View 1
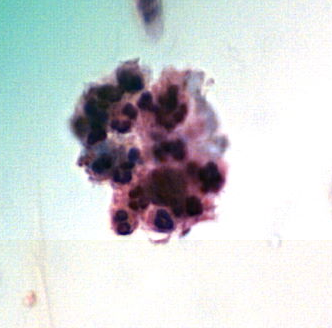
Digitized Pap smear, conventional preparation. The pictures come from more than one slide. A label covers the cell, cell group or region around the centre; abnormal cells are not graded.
Screening result: unsuitable for assessment
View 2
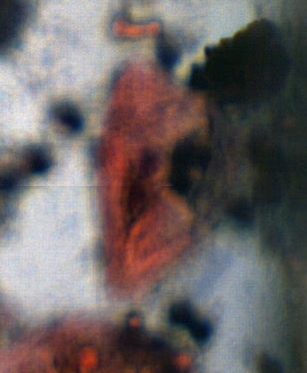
Screening result: unsuitable for assessment
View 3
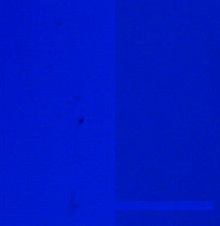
Screening result: unsuitable for assessment
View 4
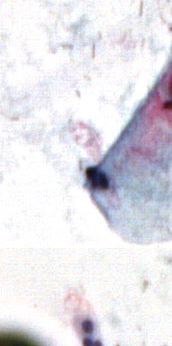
Screening result: unsuitable for assessment
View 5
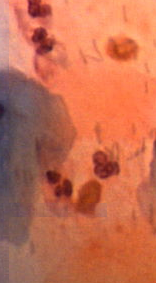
Screening result: unsuitable for assessment
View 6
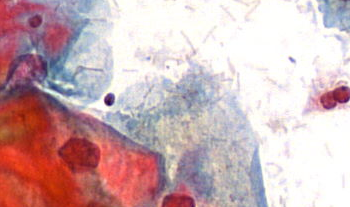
Screening result: normal, NILM